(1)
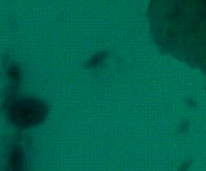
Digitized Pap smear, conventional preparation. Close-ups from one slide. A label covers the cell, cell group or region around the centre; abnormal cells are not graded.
Classified as unsuitable for assessment.
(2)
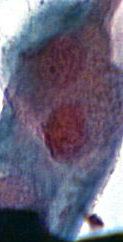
Seen here: epithelial cell abnormality.
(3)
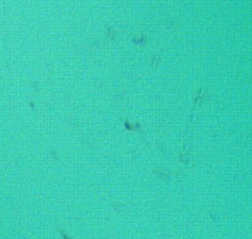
Classified as unsuitable for assessment.
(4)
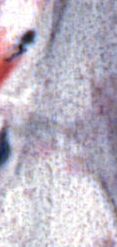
Read as unsuitable for assessment.